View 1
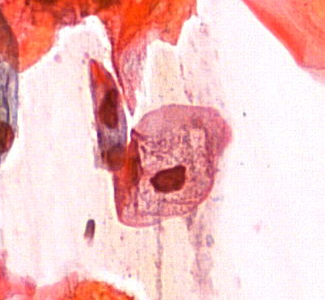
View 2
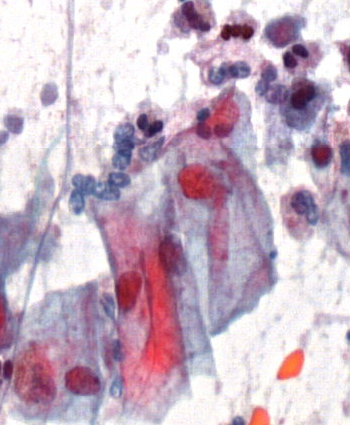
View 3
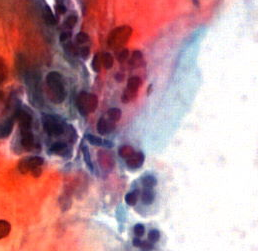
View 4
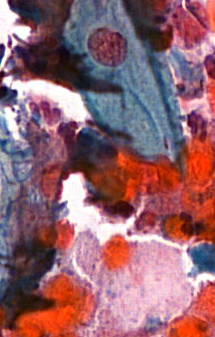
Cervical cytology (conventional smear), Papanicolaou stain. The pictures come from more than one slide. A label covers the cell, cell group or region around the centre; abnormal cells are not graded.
View 1: negative for intraepithelial lesion or malignancy (NILM)
View 2: negative for intraepithelial lesion or malignancy (NILM)
View 3: not interpretable
View 4: abnormal epithelial cells